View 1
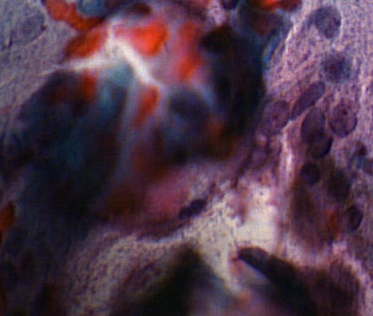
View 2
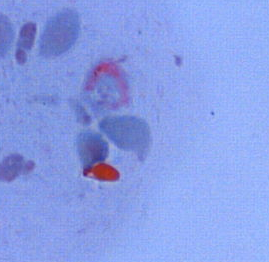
Papanicolaou-stained cervical smear.
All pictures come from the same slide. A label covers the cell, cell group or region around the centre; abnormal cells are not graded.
{"view_1": "not interpretable", "view_2": "not interpretable"}